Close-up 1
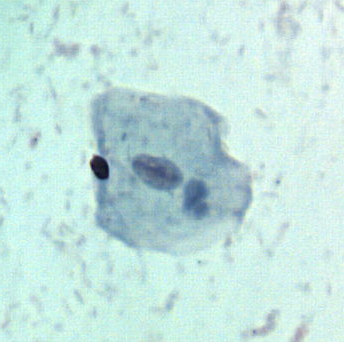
Digitized Pap smear, conventional preparation.
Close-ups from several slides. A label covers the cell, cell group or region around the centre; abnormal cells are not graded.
Screening result: normal, NILM
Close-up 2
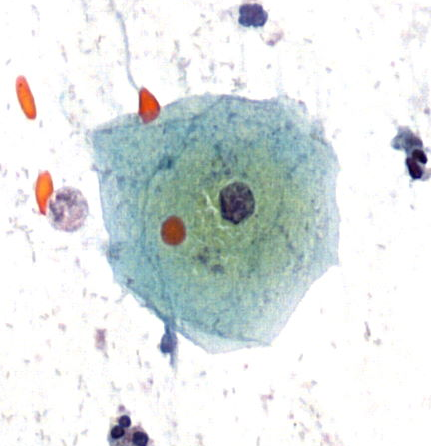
Screening result: normal, NILM
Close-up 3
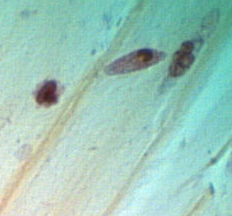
Screening result: not interpretable
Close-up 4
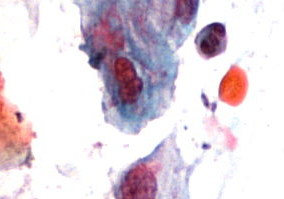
Screening result: not interpretable
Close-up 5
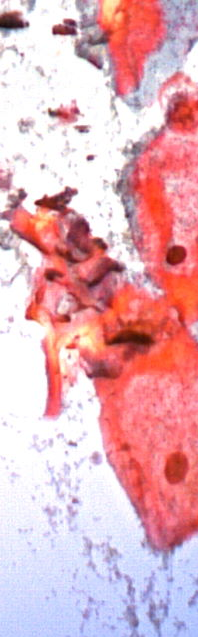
Screening result: not interpretable